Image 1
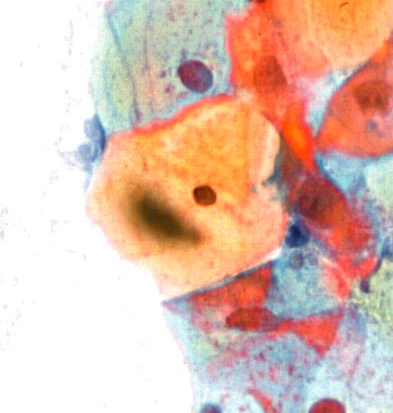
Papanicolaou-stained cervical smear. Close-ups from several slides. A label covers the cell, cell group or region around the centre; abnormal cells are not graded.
Screening result: normal, NILM
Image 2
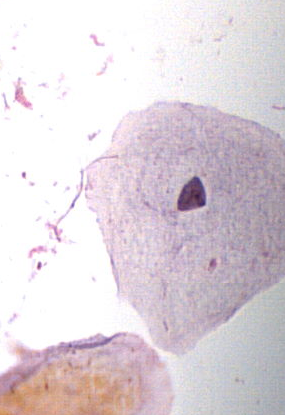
Screening result: normal, NILM
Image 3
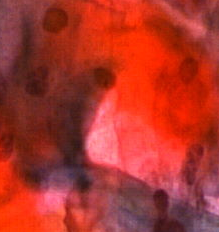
Screening result: not interpretable
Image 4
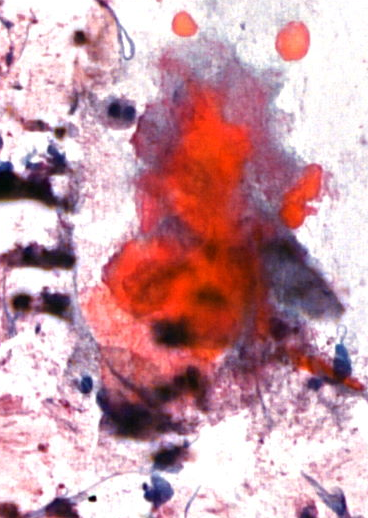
Screening result: abnormal epithelial cells
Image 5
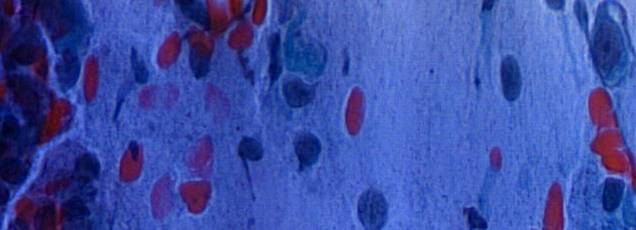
Screening result: not interpretable